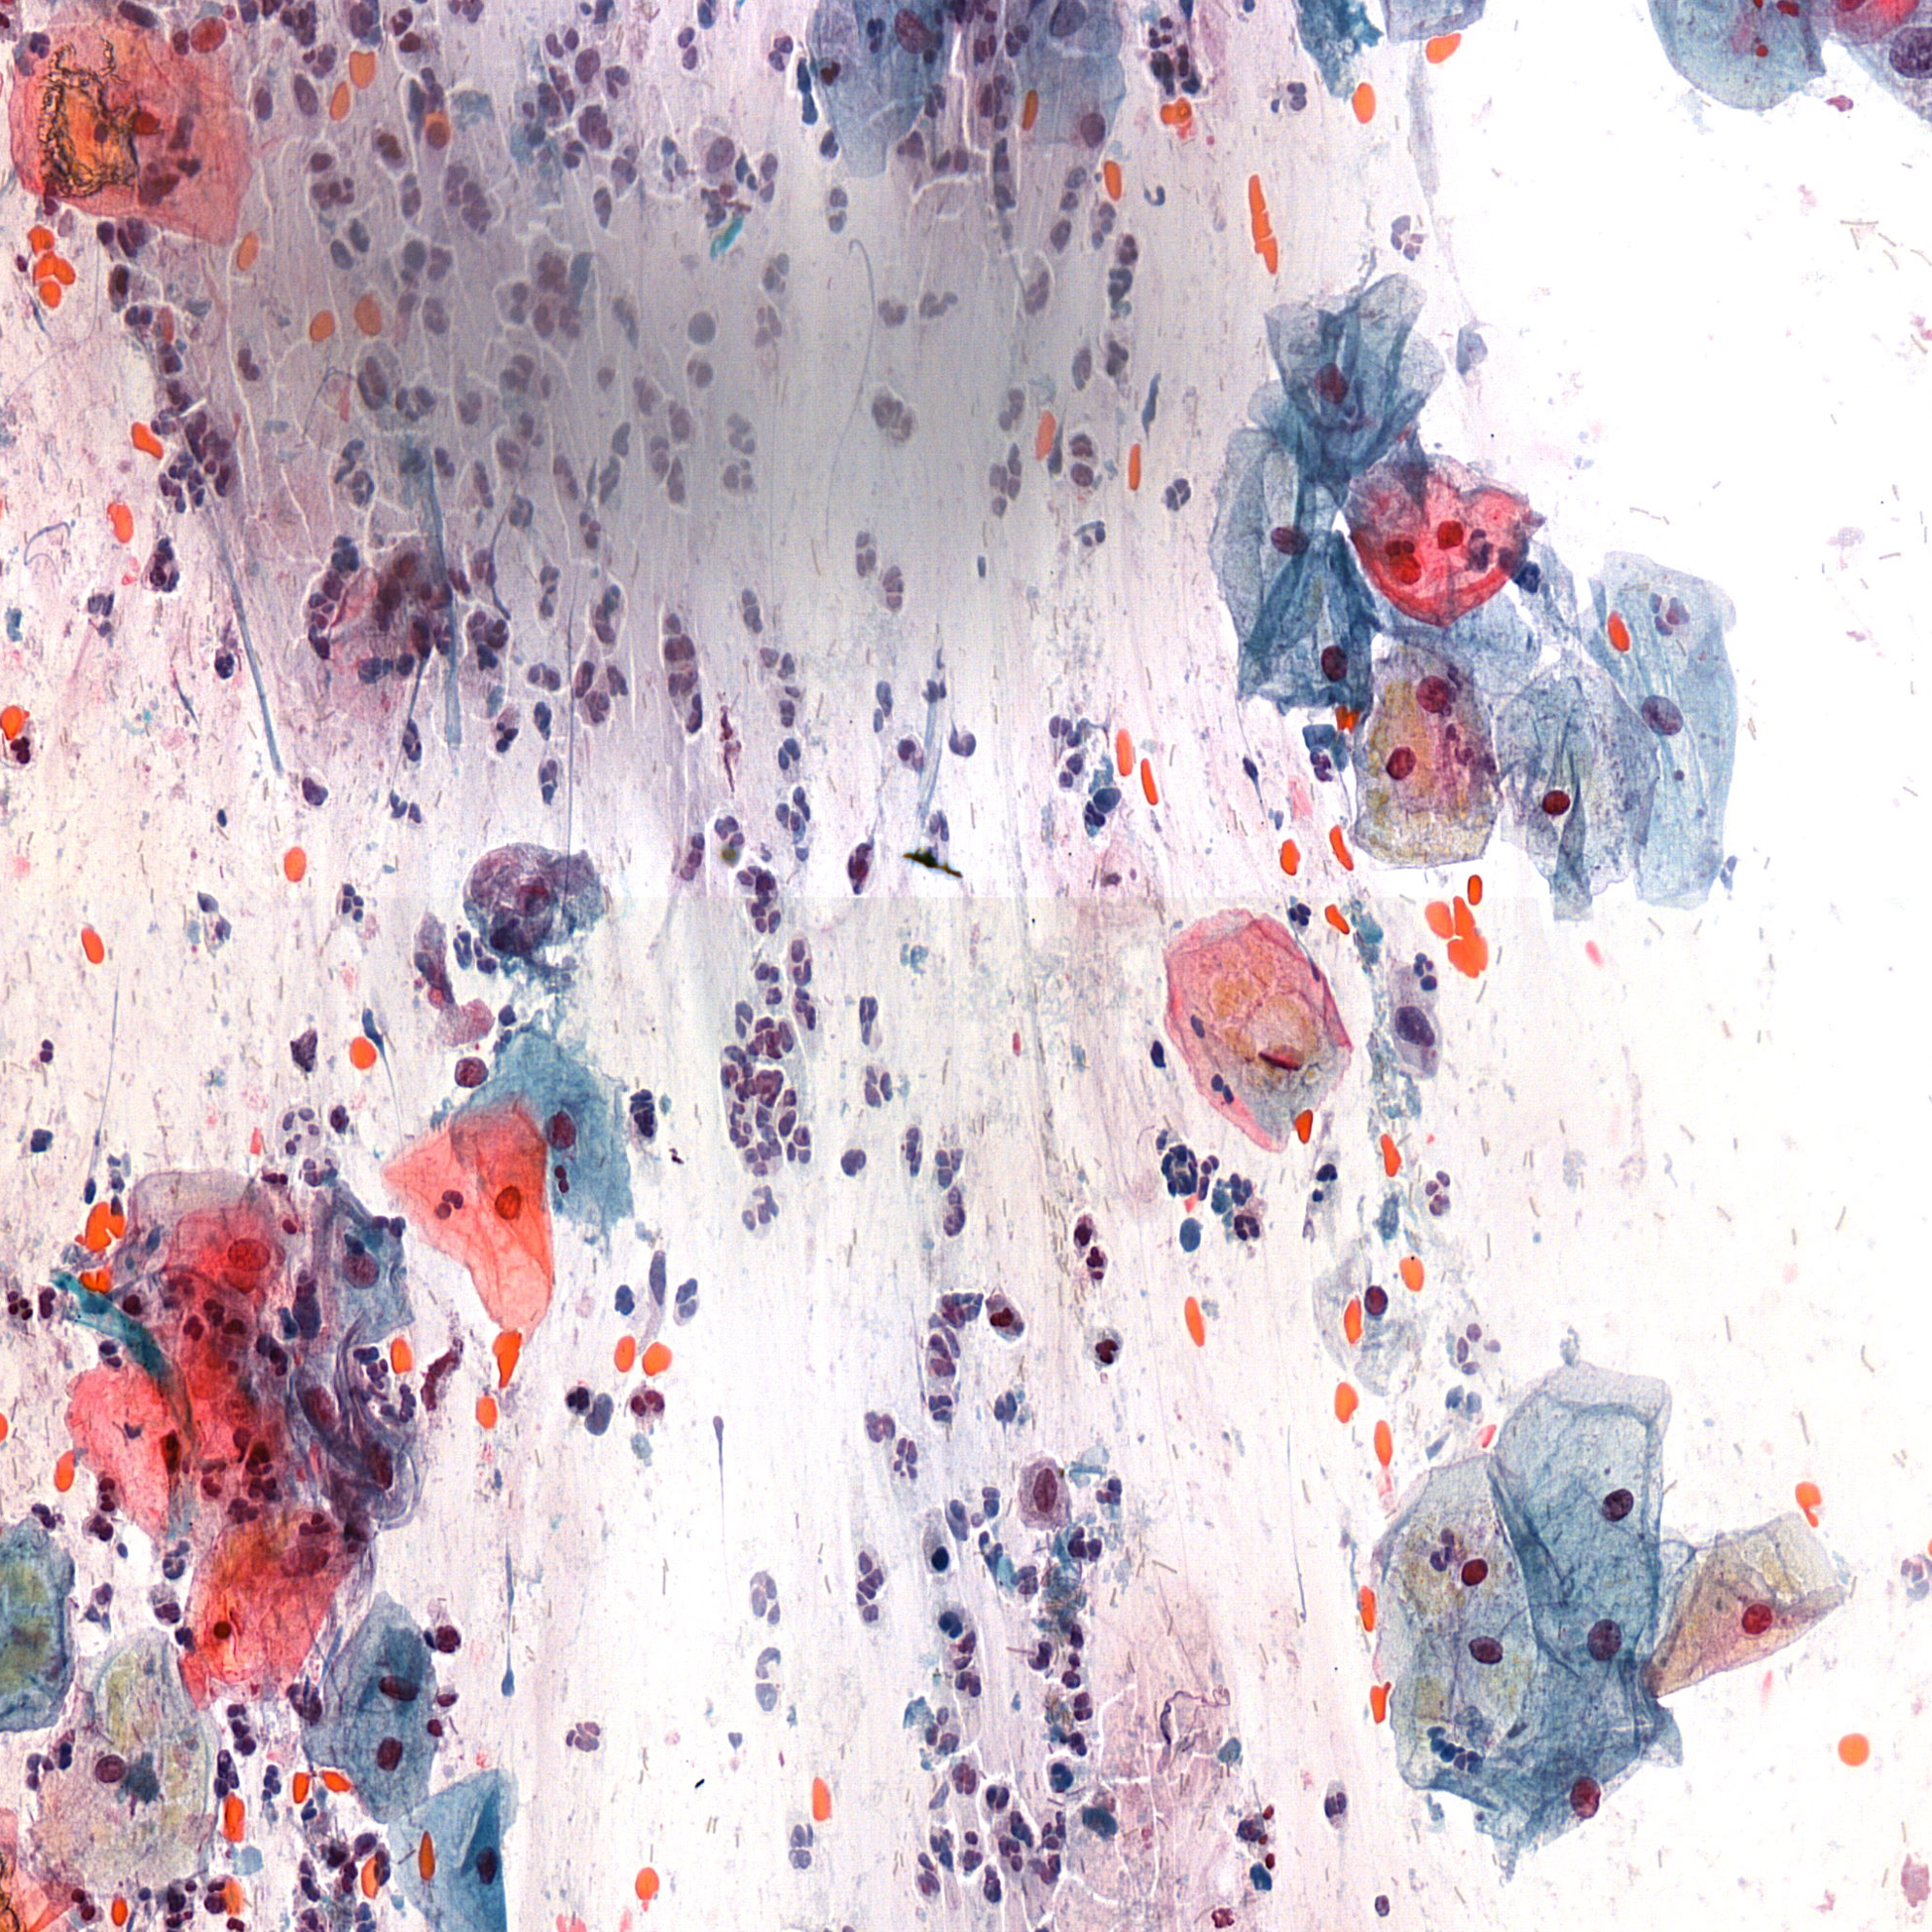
Digitized Pap smear, conventional preparation.
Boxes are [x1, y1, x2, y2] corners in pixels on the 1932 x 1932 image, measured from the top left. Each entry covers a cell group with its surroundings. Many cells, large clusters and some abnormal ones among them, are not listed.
1. Abnormal epithelial cells: [1560, 0, 1932, 199]
2. Abnormal epithelial cells: [1077, 820, 1440, 1233]